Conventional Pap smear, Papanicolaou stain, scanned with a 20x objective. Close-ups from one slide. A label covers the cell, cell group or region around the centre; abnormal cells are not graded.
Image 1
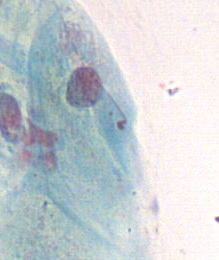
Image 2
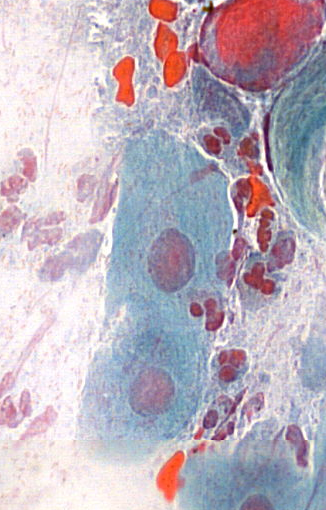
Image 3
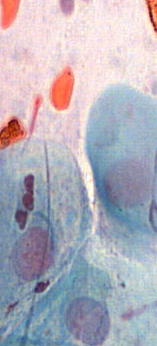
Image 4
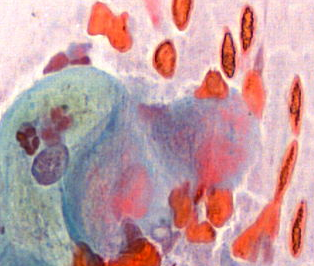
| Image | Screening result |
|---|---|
| 1 | normal cells (NILM) |
| 2 | abnormal cells (epithelial cell abnormality) |
| 3 | abnormal cells (epithelial cell abnormality) |
| 4 | abnormal cells (epithelial cell abnormality) |